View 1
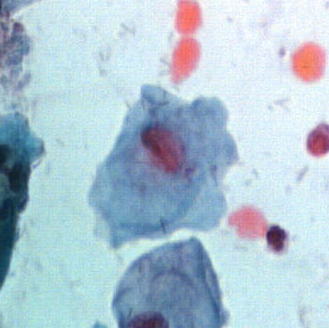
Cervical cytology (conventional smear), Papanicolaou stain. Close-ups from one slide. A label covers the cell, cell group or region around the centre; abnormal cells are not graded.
Negative for intraepithelial lesion or malignancy (NILM).
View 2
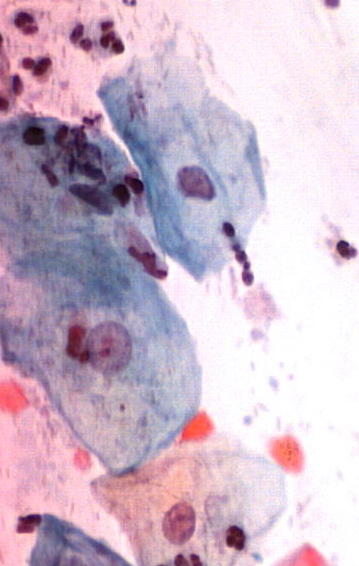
Seen here: negative for intraepithelial lesion or malignancy (NILM).
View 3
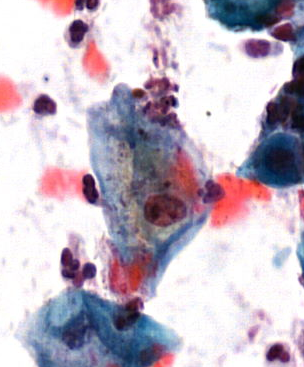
Read as negative for intraepithelial lesion or malignancy (NILM).
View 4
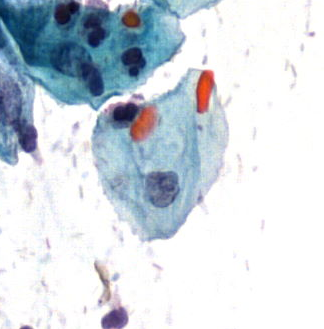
Read as abnormal cells (epithelial cell abnormality).
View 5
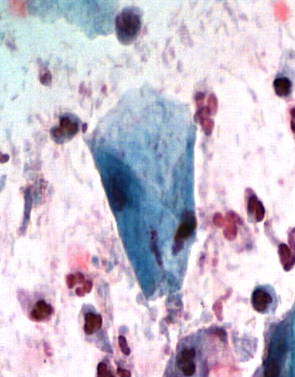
Read as negative for intraepithelial lesion or malignancy (NILM).